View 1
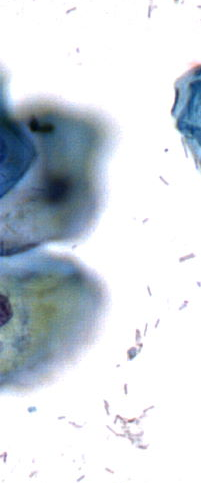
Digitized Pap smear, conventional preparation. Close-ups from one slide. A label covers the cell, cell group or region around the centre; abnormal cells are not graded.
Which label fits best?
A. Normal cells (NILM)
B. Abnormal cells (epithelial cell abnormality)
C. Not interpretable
C. Not interpretable
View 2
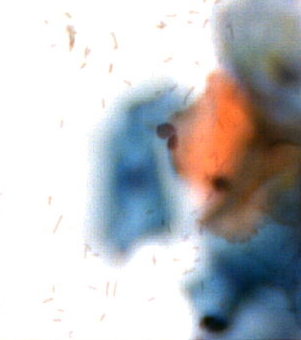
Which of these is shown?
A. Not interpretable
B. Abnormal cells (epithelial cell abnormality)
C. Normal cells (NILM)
A. Not interpretable
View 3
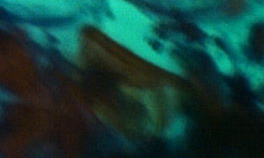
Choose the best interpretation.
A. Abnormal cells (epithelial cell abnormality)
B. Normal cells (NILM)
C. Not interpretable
C. Not interpretable